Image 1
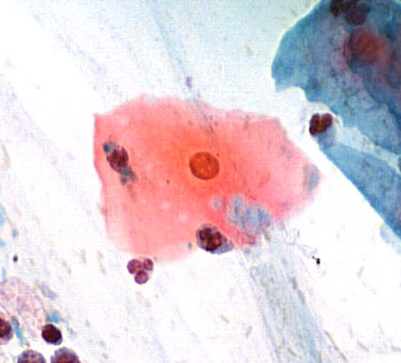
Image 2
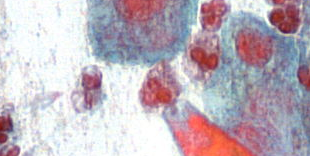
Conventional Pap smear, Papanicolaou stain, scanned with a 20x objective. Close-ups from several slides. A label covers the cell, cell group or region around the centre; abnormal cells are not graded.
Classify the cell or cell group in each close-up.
Image 1: no epithelial abnormality (NILM)
Image 2: not interpretable